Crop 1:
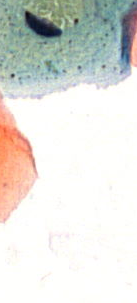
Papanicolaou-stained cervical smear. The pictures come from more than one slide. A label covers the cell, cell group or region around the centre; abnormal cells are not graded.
{"screening_result": "normal cells (NILM)"}
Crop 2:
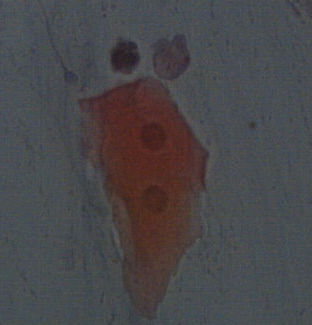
{"screening_result": "normal cells (NILM)"}